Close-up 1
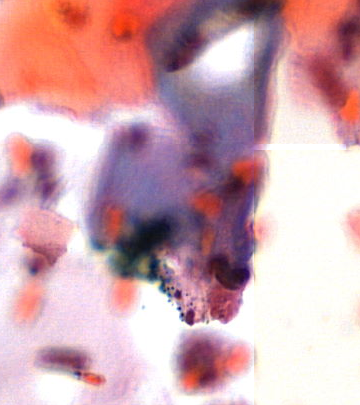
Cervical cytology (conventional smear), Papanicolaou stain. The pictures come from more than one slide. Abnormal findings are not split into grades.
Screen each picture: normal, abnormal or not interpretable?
Read as not suitable for evaluation.
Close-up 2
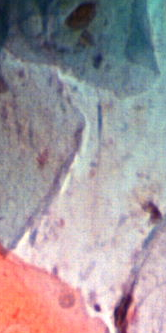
Seen here: not suitable for evaluation.
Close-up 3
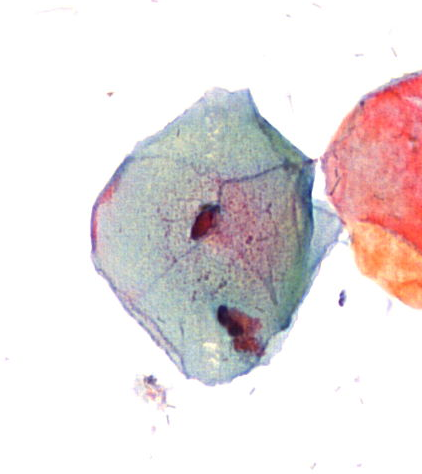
Read as negative for intraepithelial lesion or malignancy (NILM).
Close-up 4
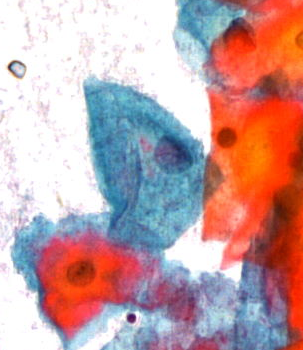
Classified as negative for intraepithelial lesion or malignancy (NILM).
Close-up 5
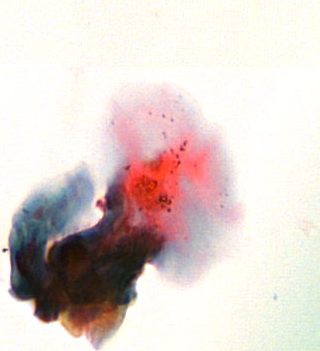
Read as not suitable for evaluation.
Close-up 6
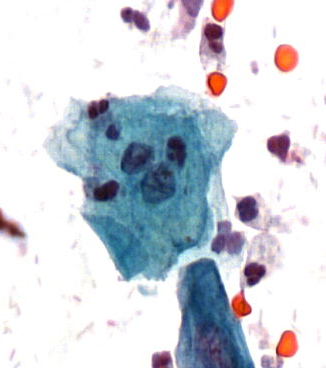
Abnormal cells (epithelial cell abnormality).
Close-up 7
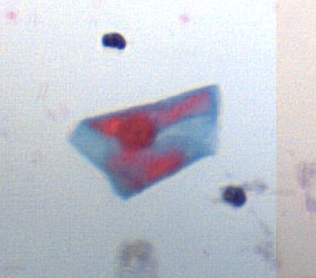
Read as not suitable for evaluation.
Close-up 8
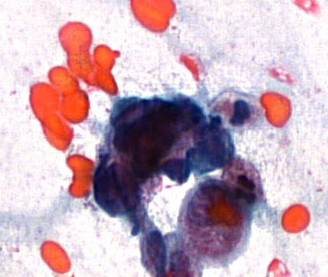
Interpretation: abnormal cells (epithelial cell abnormality).